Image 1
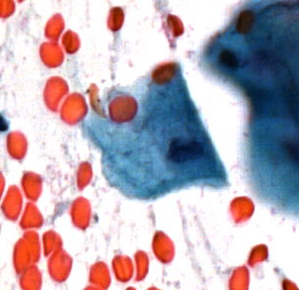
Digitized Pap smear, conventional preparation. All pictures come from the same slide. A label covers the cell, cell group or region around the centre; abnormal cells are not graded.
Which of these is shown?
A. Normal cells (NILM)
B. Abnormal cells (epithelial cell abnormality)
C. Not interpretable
A. Normal cells (NILM)
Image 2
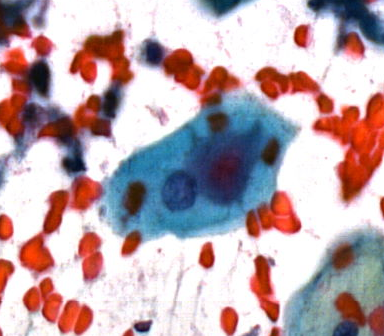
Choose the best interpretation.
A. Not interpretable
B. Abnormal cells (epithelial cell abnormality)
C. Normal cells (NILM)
C. Normal cells (NILM)
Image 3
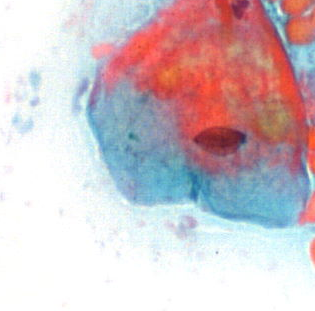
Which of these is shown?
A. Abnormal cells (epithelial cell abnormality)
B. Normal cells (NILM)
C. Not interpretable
B. Normal cells (NILM)